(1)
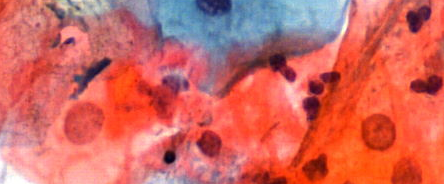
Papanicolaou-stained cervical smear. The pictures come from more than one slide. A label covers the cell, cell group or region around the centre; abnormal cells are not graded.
Screening result: negative for intraepithelial lesion or malignancy (NILM)
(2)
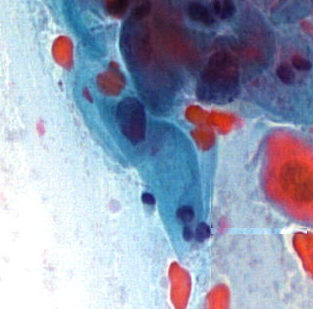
Screening result: abnormal epithelial cells
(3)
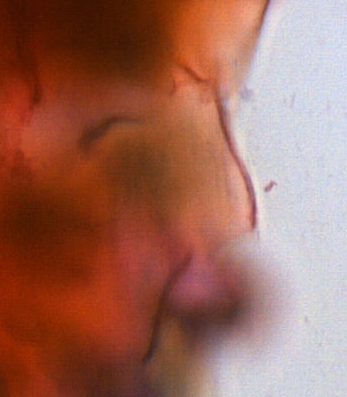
Screening result: not suitable for evaluation
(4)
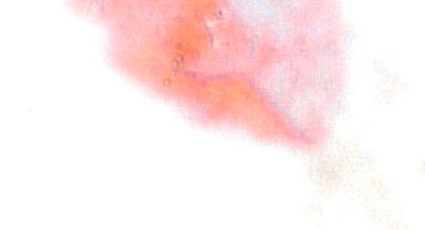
Screening result: not suitable for evaluation
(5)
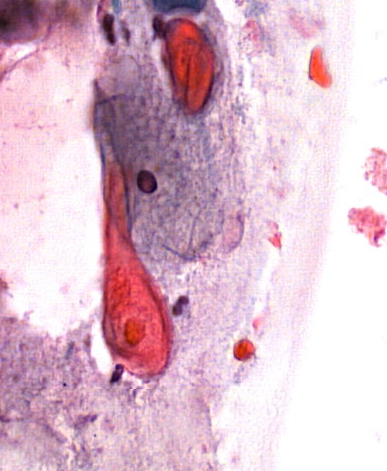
Screening result: negative for intraepithelial lesion or malignancy (NILM)